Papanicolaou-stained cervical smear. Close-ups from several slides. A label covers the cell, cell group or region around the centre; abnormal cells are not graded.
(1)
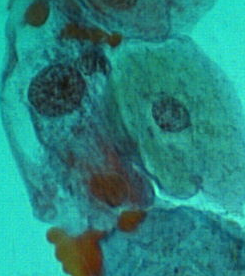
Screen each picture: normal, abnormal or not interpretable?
Abnormal epithelial cells.
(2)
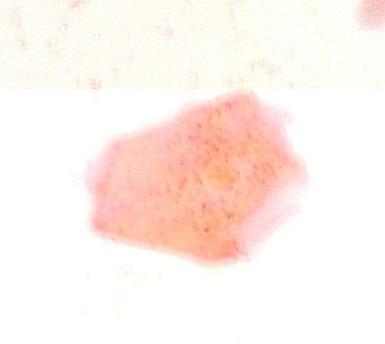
Seen here: unsuitable for assessment.